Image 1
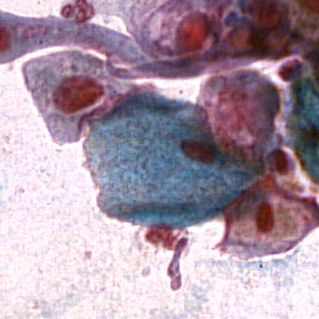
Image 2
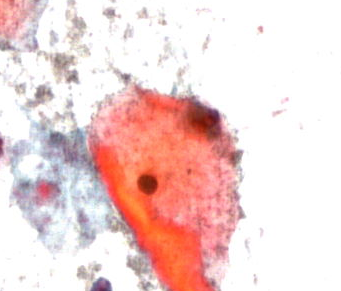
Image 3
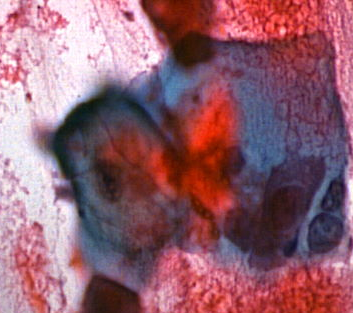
Conventional Pap smear, Papanicolaou stain, scanned with a 20x objective.
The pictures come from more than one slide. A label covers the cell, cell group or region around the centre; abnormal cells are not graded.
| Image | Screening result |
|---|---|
| 1 | epithelial cell abnormality |
| 2 | normal, NILM |
| 3 | epithelial cell abnormality |